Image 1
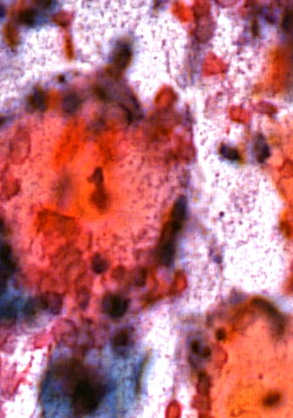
Conventional Pap smear, Papanicolaou stain, scanned with a 20x objective.
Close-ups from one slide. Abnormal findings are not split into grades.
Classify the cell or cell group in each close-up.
Not suitable for evaluation.
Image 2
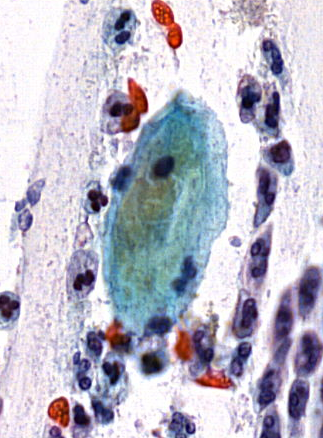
Interpretation: negative for intraepithelial lesion or malignancy (NILM).
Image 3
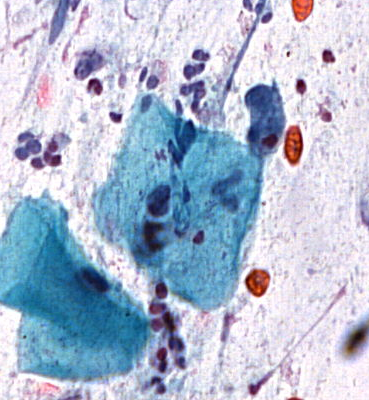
Negative for intraepithelial lesion or malignancy (NILM).
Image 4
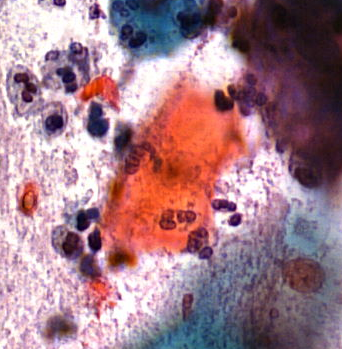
Read as not suitable for evaluation.
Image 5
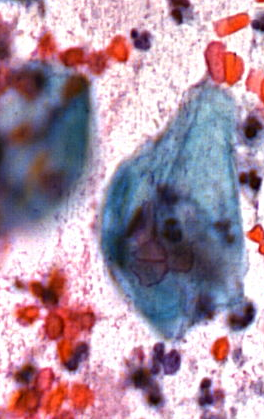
Not suitable for evaluation.
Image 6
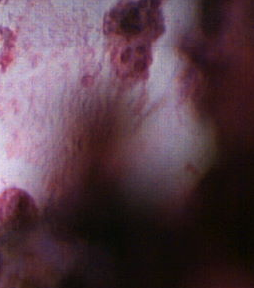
Read as not suitable for evaluation.
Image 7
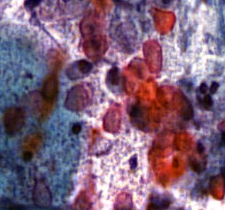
Seen here: not suitable for evaluation.
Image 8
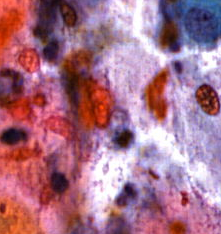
Read as not suitable for evaluation.